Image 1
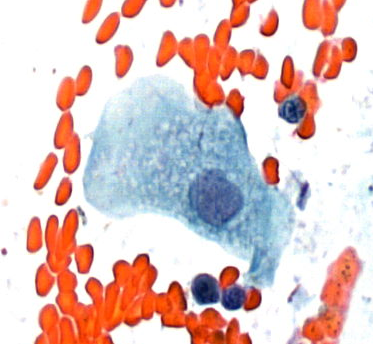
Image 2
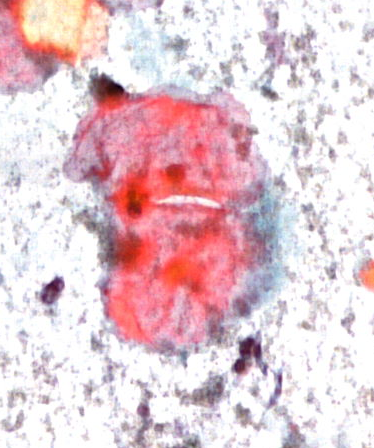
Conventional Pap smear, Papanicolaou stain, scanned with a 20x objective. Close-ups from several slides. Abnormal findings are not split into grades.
Image 1: epithelial cell abnormality
Image 2: unsuitable for assessment